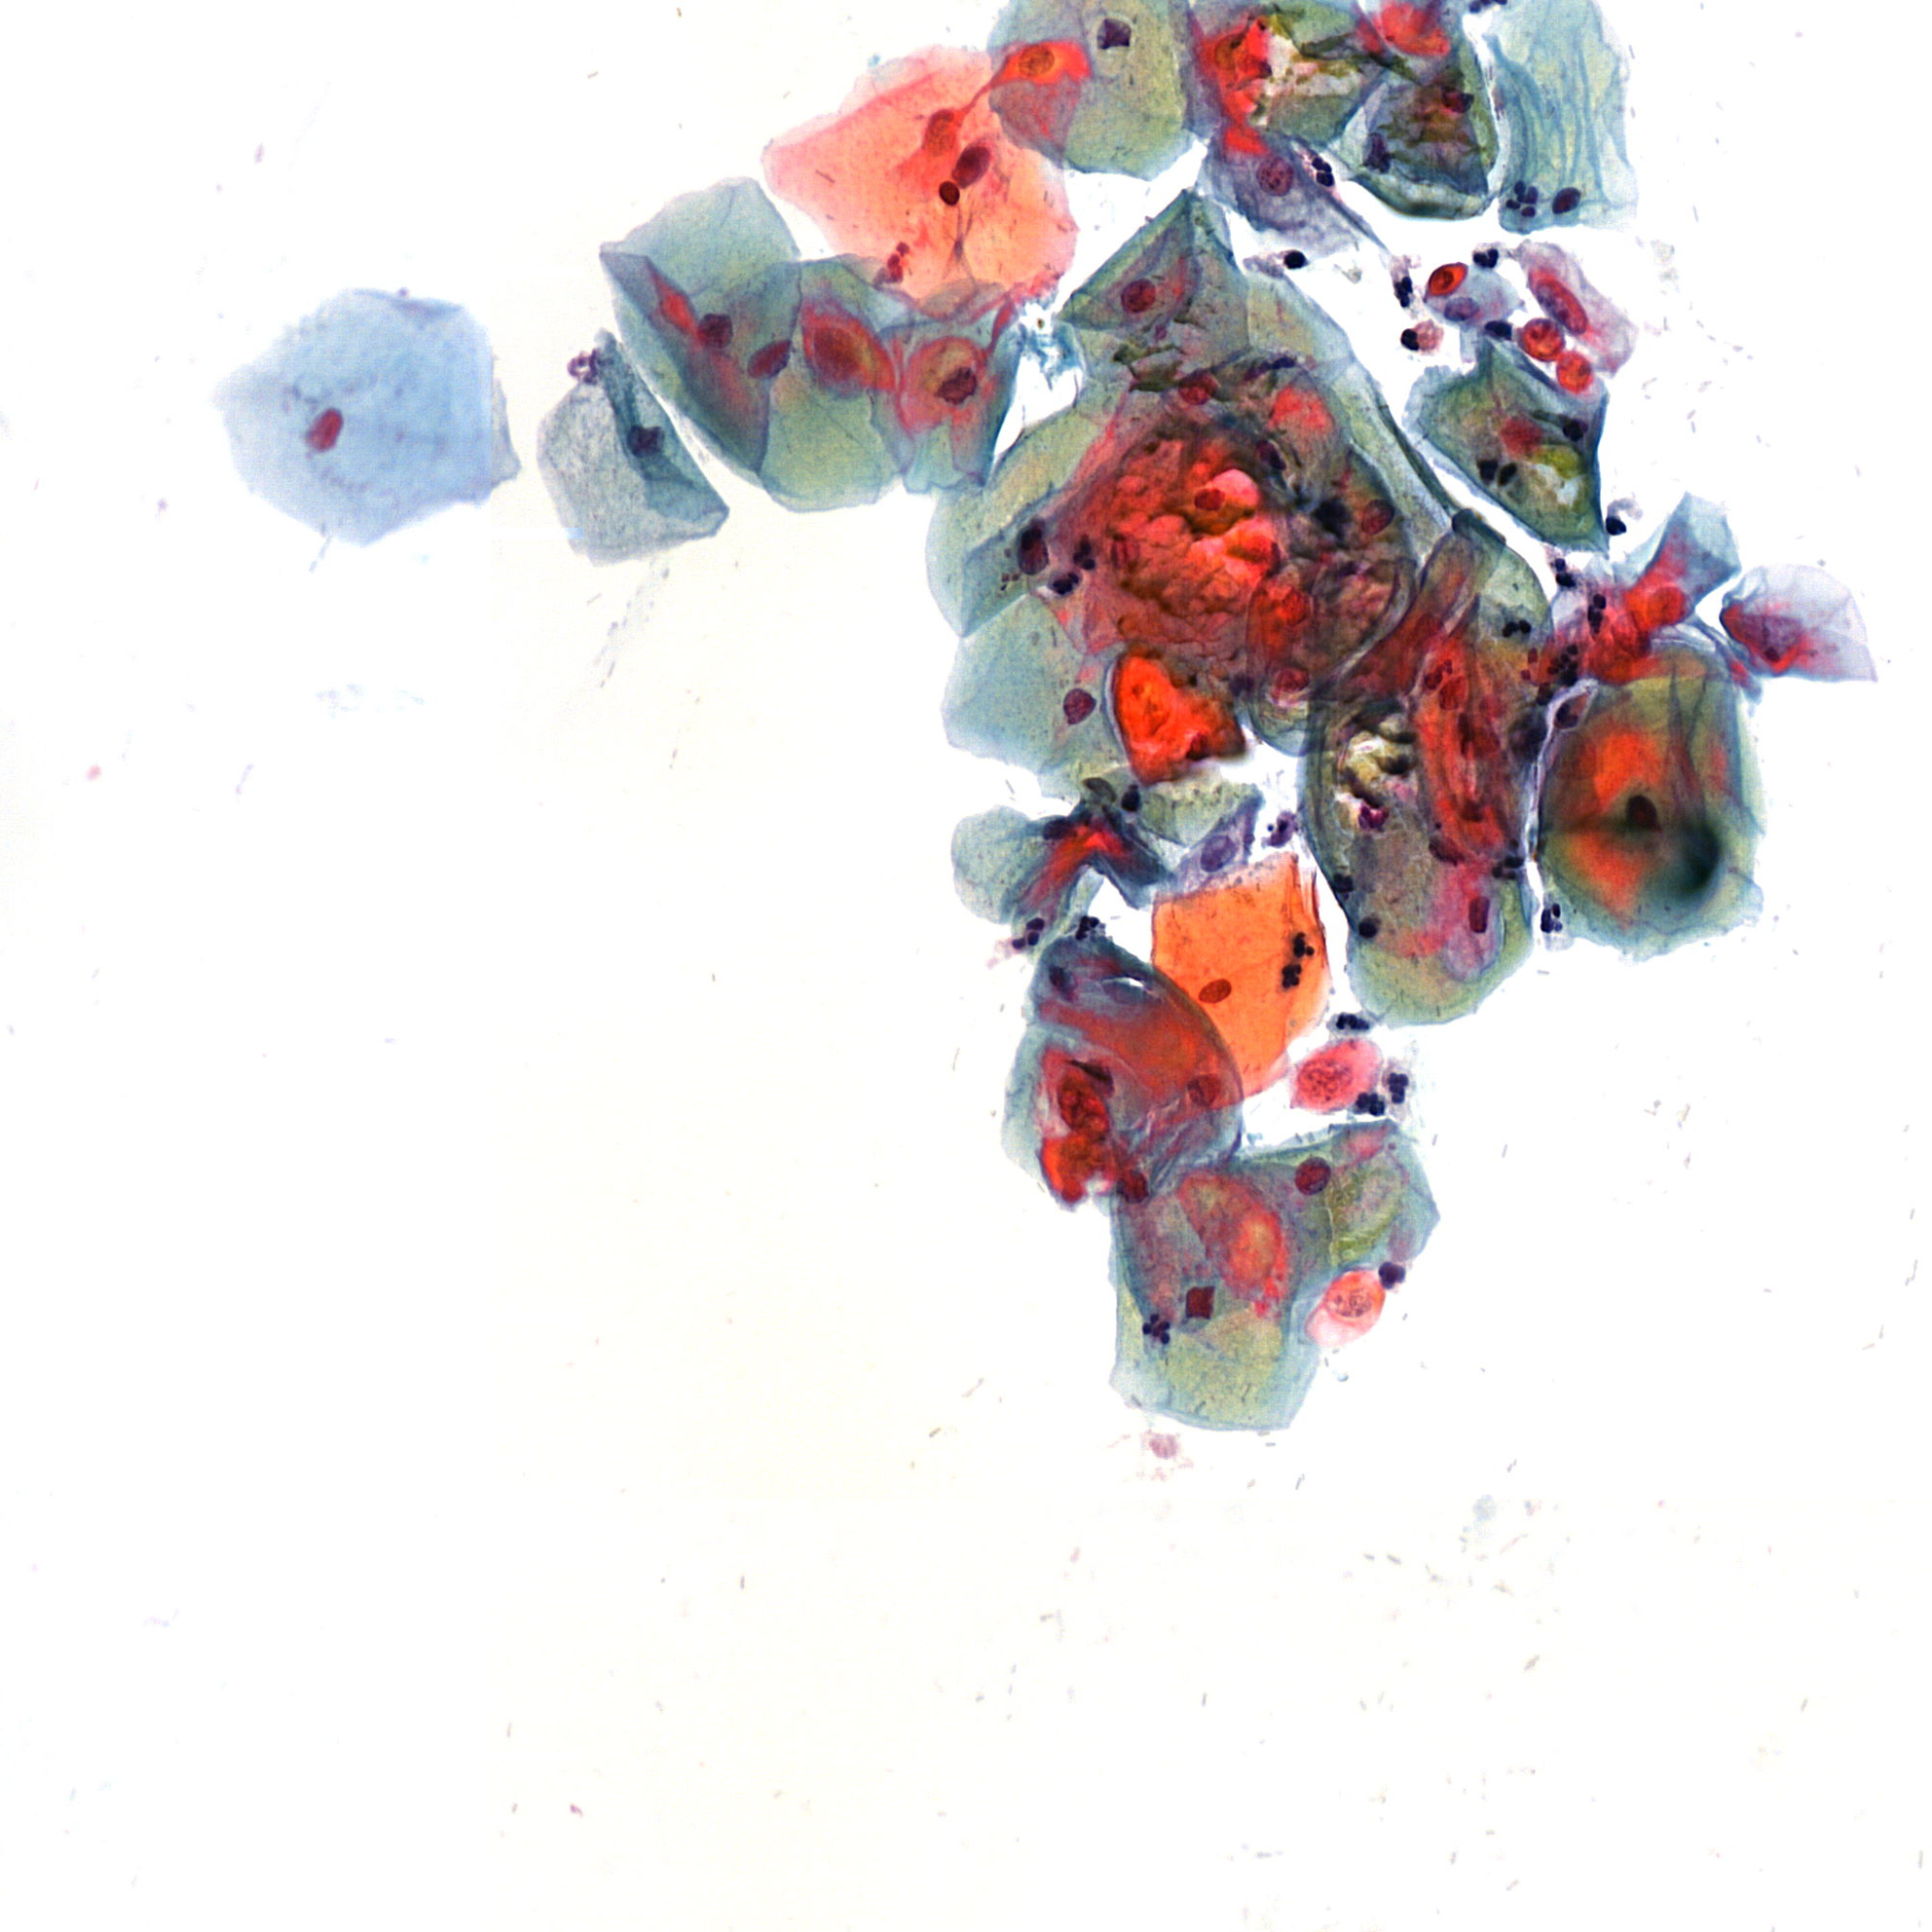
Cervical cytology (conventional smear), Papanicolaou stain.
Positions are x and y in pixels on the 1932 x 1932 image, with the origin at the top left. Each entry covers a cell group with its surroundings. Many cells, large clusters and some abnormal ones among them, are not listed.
- x=963, y=196: normal cells (NILM)
- x=366, y=416: normal cells (NILM)
- x=1468, y=558: unsuitable for assessment
- x=1647, y=834: normal cells (NILM)